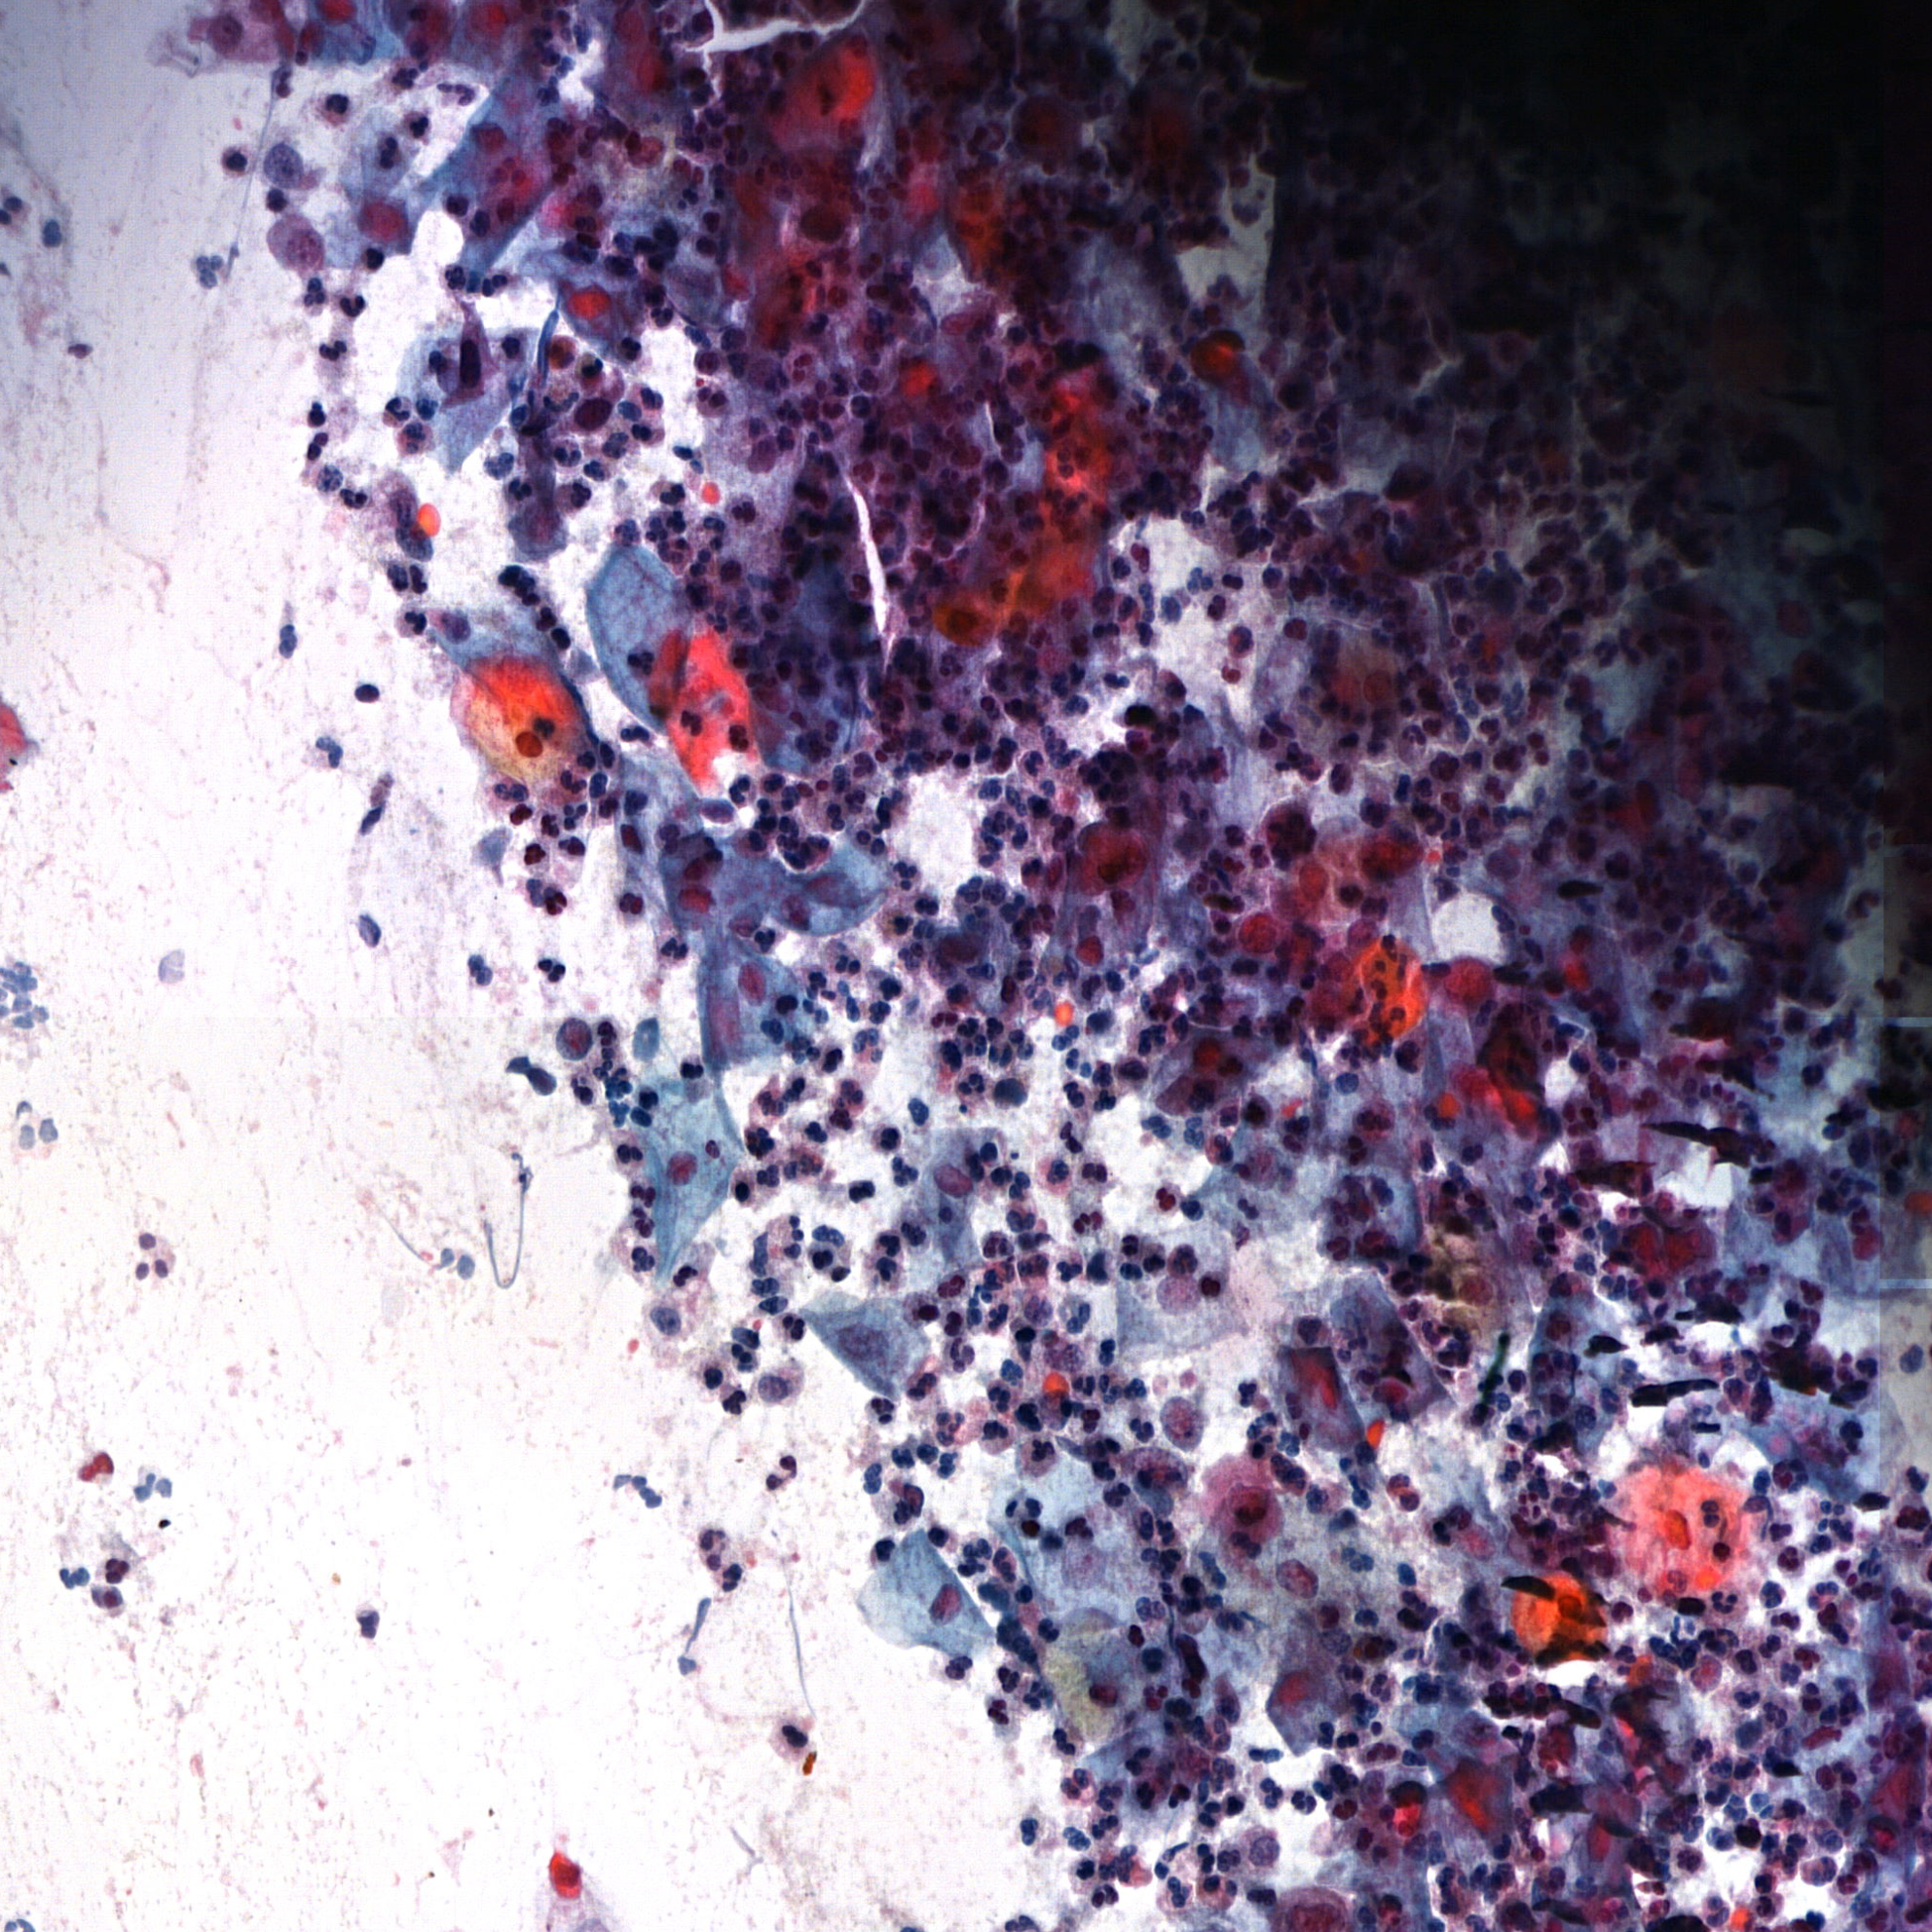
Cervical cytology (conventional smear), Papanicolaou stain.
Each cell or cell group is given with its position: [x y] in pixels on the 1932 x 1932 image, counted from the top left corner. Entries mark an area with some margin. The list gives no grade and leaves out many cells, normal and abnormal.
Abnormal cells (epithelial cell abnormality): [484 391]; [1375 1000]; [868 1345]; [1677 1538]
Negative for intraepithelial lesion or malignancy (NILM): [513 716]; [926 1595]
Not suitable for evaluation: [1144 780]; [749 888]; [1770 1249]; [1884 1585]